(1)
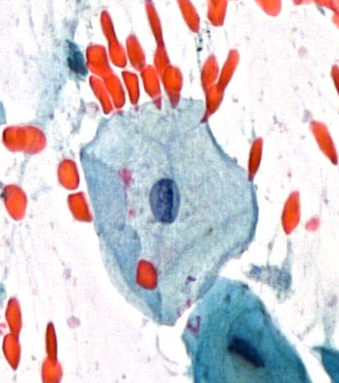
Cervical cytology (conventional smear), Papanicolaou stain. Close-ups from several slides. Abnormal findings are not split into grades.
Seen here: no epithelial abnormality (NILM).
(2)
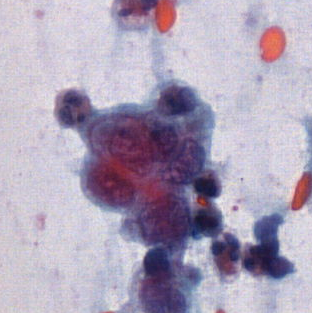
Classified as abnormal cells (epithelial cell abnormality).
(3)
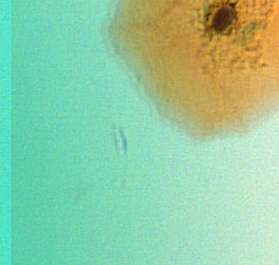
Classified as no epithelial abnormality (NILM).
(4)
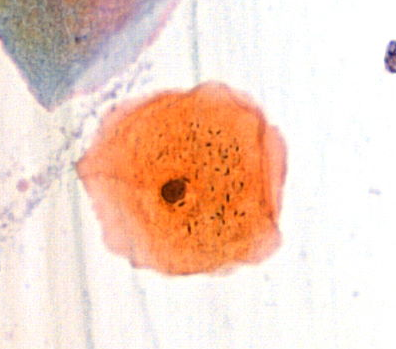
Interpretation: no epithelial abnormality (NILM).
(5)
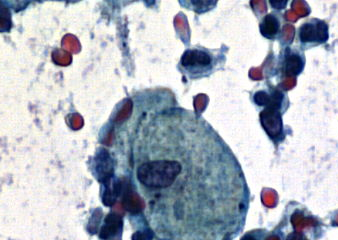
Interpretation: no epithelial abnormality (NILM).
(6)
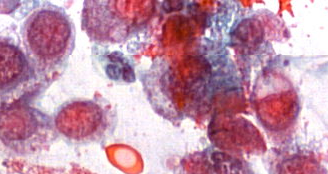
Classified as abnormal cells (epithelial cell abnormality).